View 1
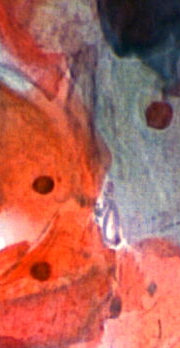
Cervical cytology (conventional smear), Papanicolaou stain.
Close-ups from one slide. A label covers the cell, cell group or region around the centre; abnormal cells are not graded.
Interpretation: normal cells (NILM).
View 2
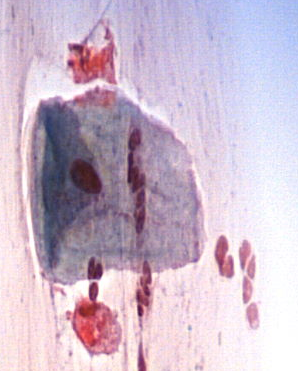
Read as normal cells (NILM).
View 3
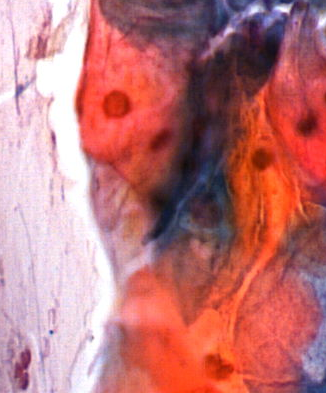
Read as normal cells (NILM).
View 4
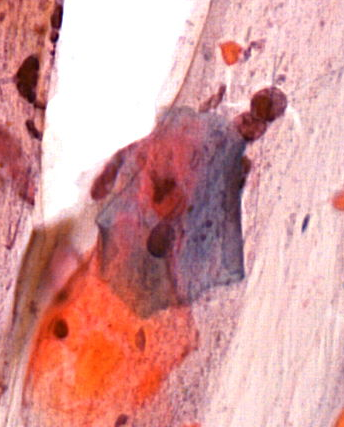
Normal cells (NILM).
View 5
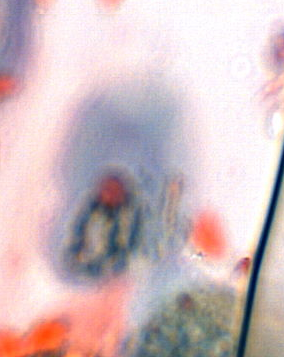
Unsuitable for assessment.
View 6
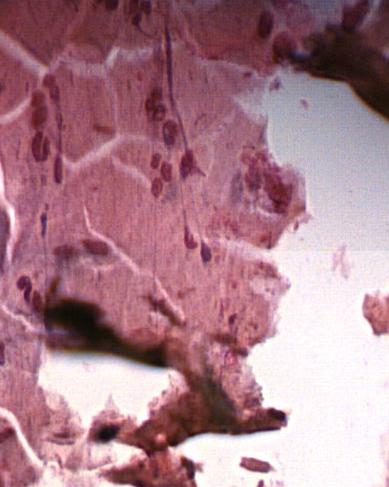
Classified as unsuitable for assessment.